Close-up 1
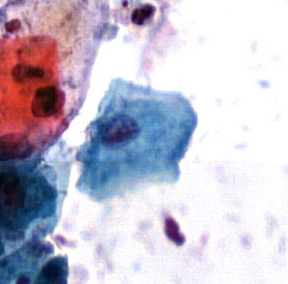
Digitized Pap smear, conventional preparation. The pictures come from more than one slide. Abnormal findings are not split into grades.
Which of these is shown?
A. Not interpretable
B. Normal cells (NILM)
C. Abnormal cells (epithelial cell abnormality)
B. Normal cells (NILM)
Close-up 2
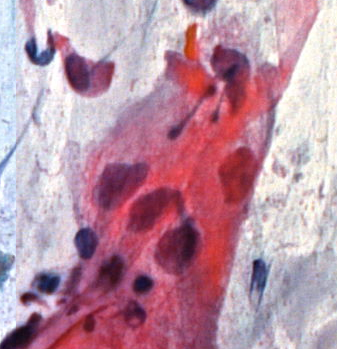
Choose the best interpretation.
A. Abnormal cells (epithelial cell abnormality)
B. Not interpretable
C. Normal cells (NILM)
A. Abnormal cells (epithelial cell abnormality)
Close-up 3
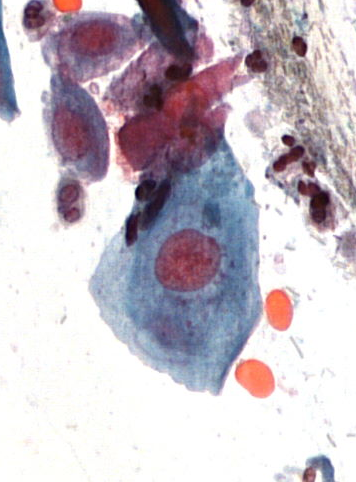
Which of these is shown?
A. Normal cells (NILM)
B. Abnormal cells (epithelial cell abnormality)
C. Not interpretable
A. Normal cells (NILM)